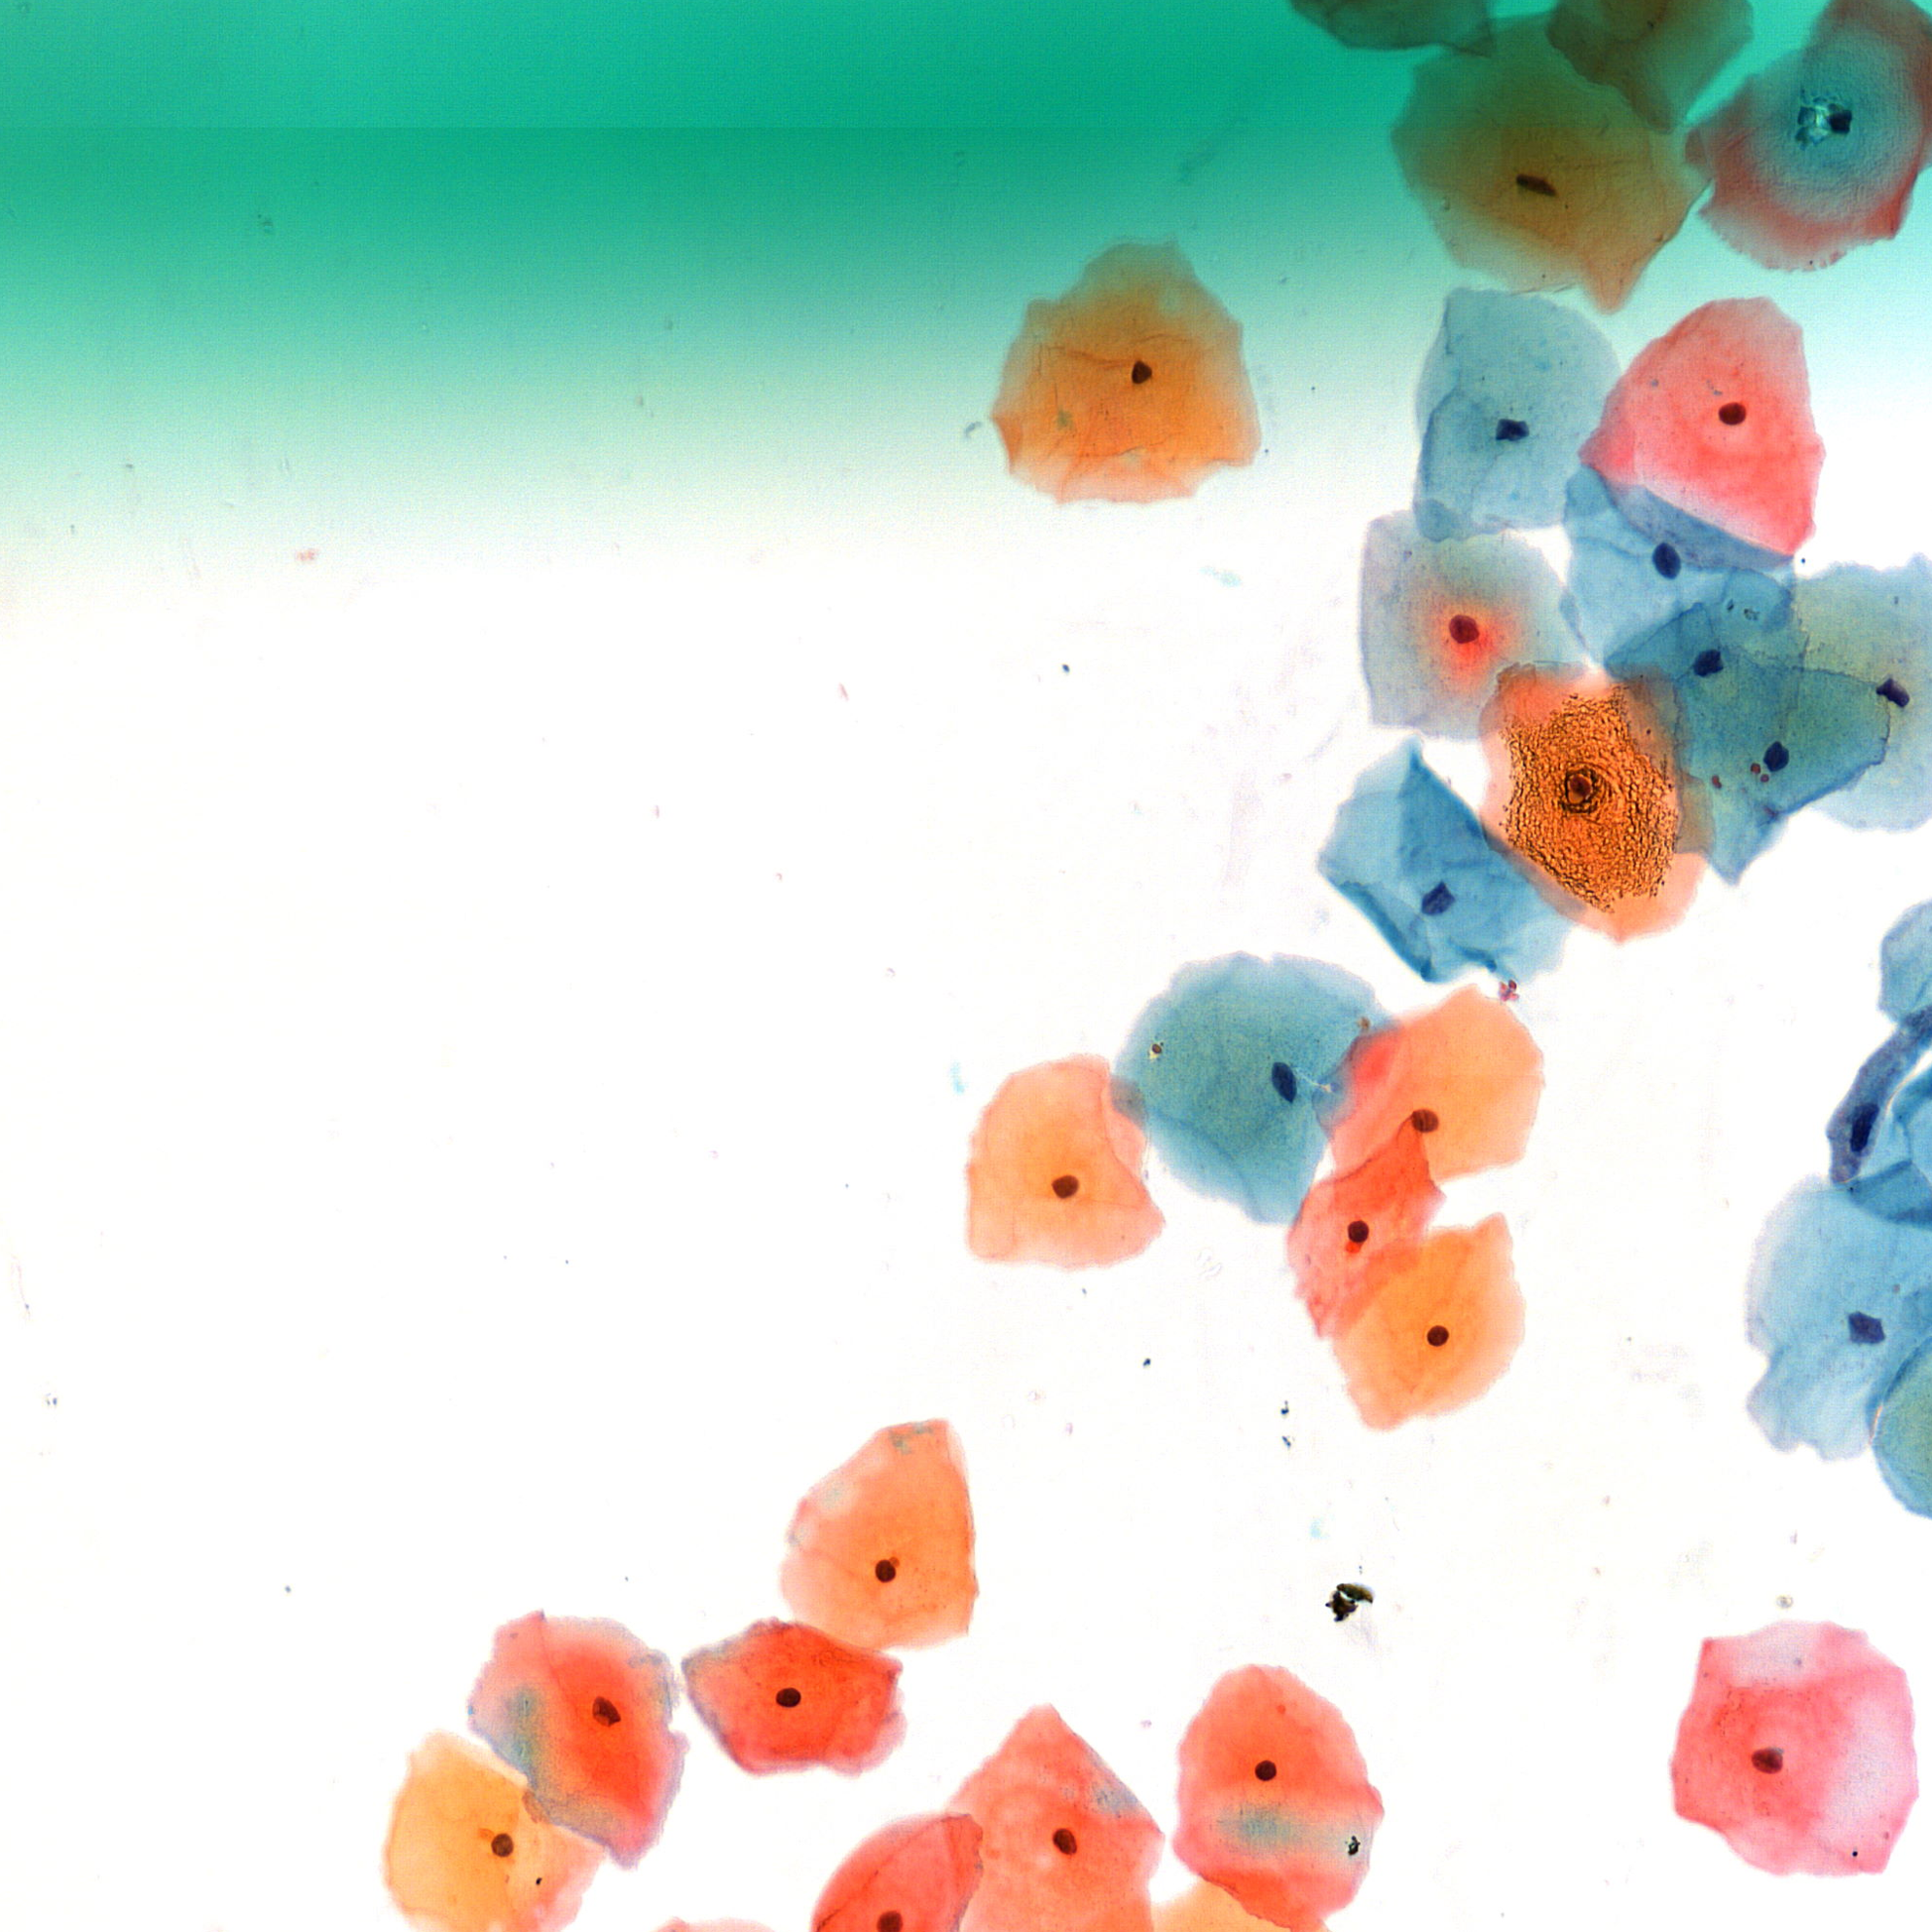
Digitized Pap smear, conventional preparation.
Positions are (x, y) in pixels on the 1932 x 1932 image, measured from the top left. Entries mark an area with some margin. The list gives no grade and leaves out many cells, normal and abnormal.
No epithelial abnormality (NILM): (1133, 409); (1740, 435); (857, 1606); (583, 1725); (1752, 1729); (1281, 1753); (1069, 1804); (487, 1834)